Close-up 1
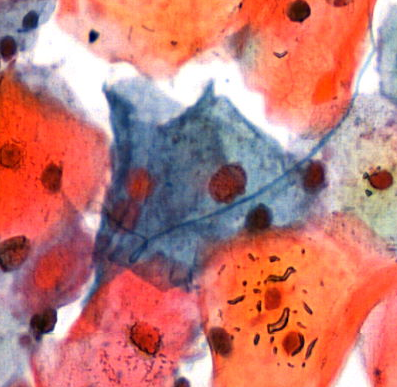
Conventional Pap smear, Papanicolaou stain, scanned with a 20x objective.
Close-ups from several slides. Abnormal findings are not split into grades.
Screening result: negative for intraepithelial lesion or malignancy (NILM)
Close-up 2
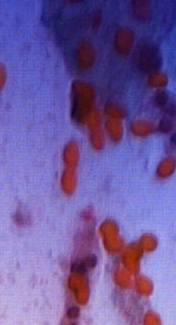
Screening result: not interpretable
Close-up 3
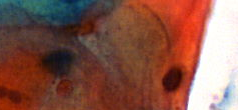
Screening result: not interpretable
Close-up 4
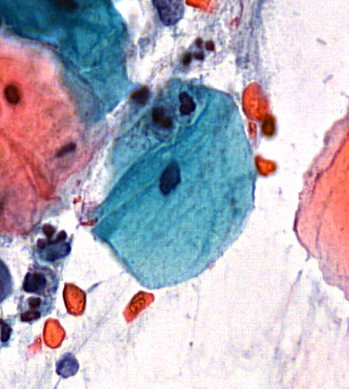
Screening result: negative for intraepithelial lesion or malignancy (NILM)